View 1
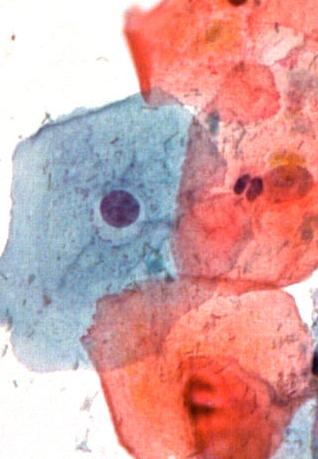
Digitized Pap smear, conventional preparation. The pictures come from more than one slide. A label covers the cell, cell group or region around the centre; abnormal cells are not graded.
Screening result: no epithelial abnormality (NILM)
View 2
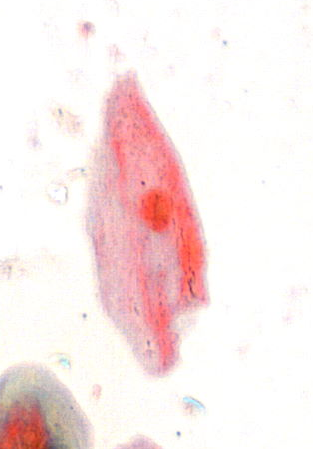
Screening result: not interpretable
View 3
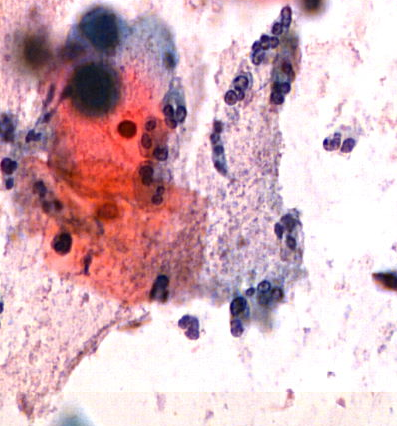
Screening result: no epithelial abnormality (NILM)
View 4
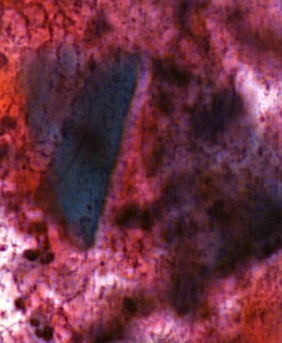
Screening result: not interpretable